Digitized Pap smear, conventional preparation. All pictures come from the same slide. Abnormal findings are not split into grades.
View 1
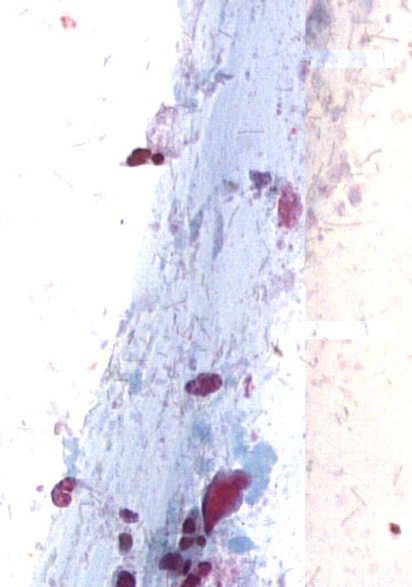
Classified as unsuitable for assessment.
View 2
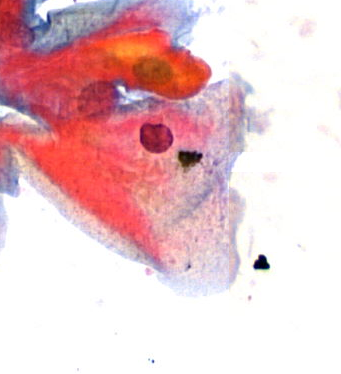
Read as no epithelial abnormality (NILM).
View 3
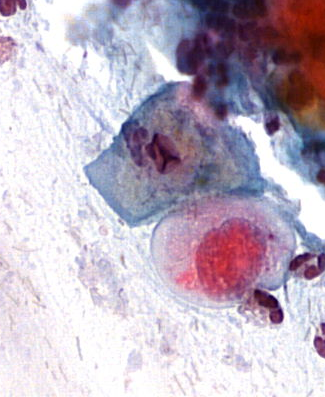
Classified as abnormal cells (epithelial cell abnormality).
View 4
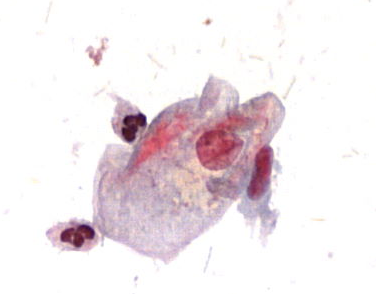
Interpretation: no epithelial abnormality (NILM).
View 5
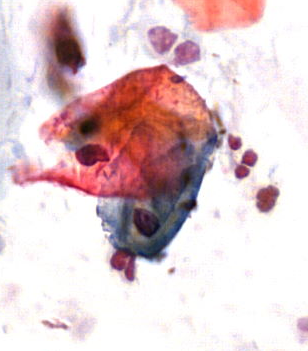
No epithelial abnormality (NILM).